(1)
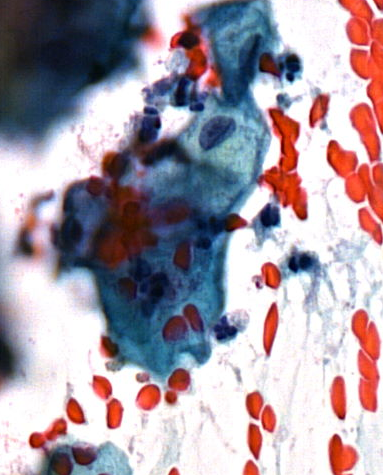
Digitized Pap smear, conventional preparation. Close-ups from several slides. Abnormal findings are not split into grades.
Classified as abnormal cells (epithelial cell abnormality).
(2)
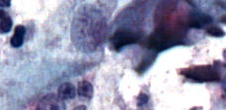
Classified as not interpretable.
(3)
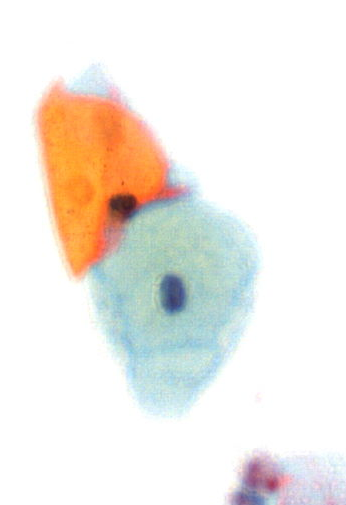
Read as normal, NILM.
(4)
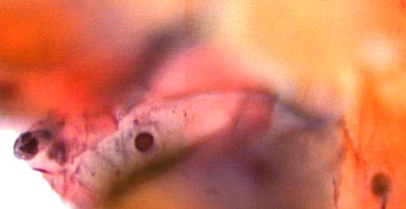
Normal, NILM.
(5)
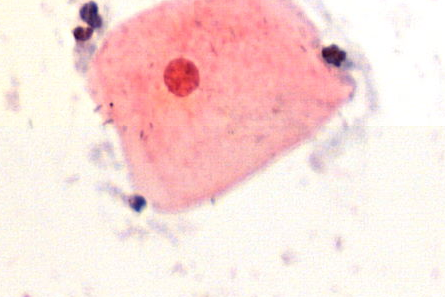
Seen here: normal, NILM.